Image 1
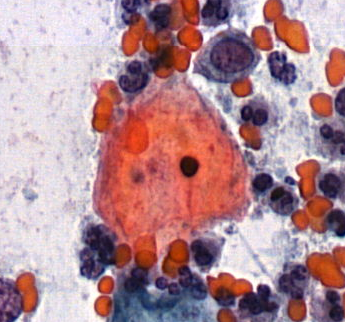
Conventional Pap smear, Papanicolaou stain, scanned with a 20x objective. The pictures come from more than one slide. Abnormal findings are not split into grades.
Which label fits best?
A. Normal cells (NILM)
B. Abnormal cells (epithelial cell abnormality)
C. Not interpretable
A. Normal cells (NILM)
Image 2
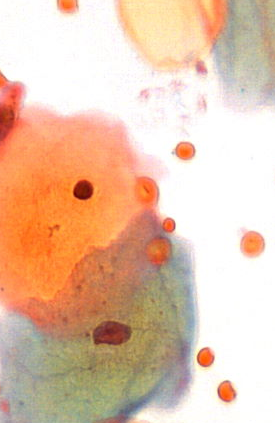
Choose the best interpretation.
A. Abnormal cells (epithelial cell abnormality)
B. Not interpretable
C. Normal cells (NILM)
C. Normal cells (NILM)
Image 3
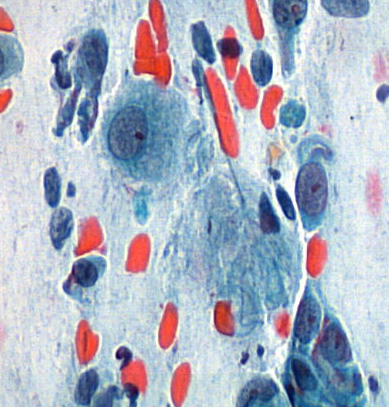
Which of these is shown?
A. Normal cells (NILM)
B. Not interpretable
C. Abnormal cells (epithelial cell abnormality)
A. Normal cells (NILM)